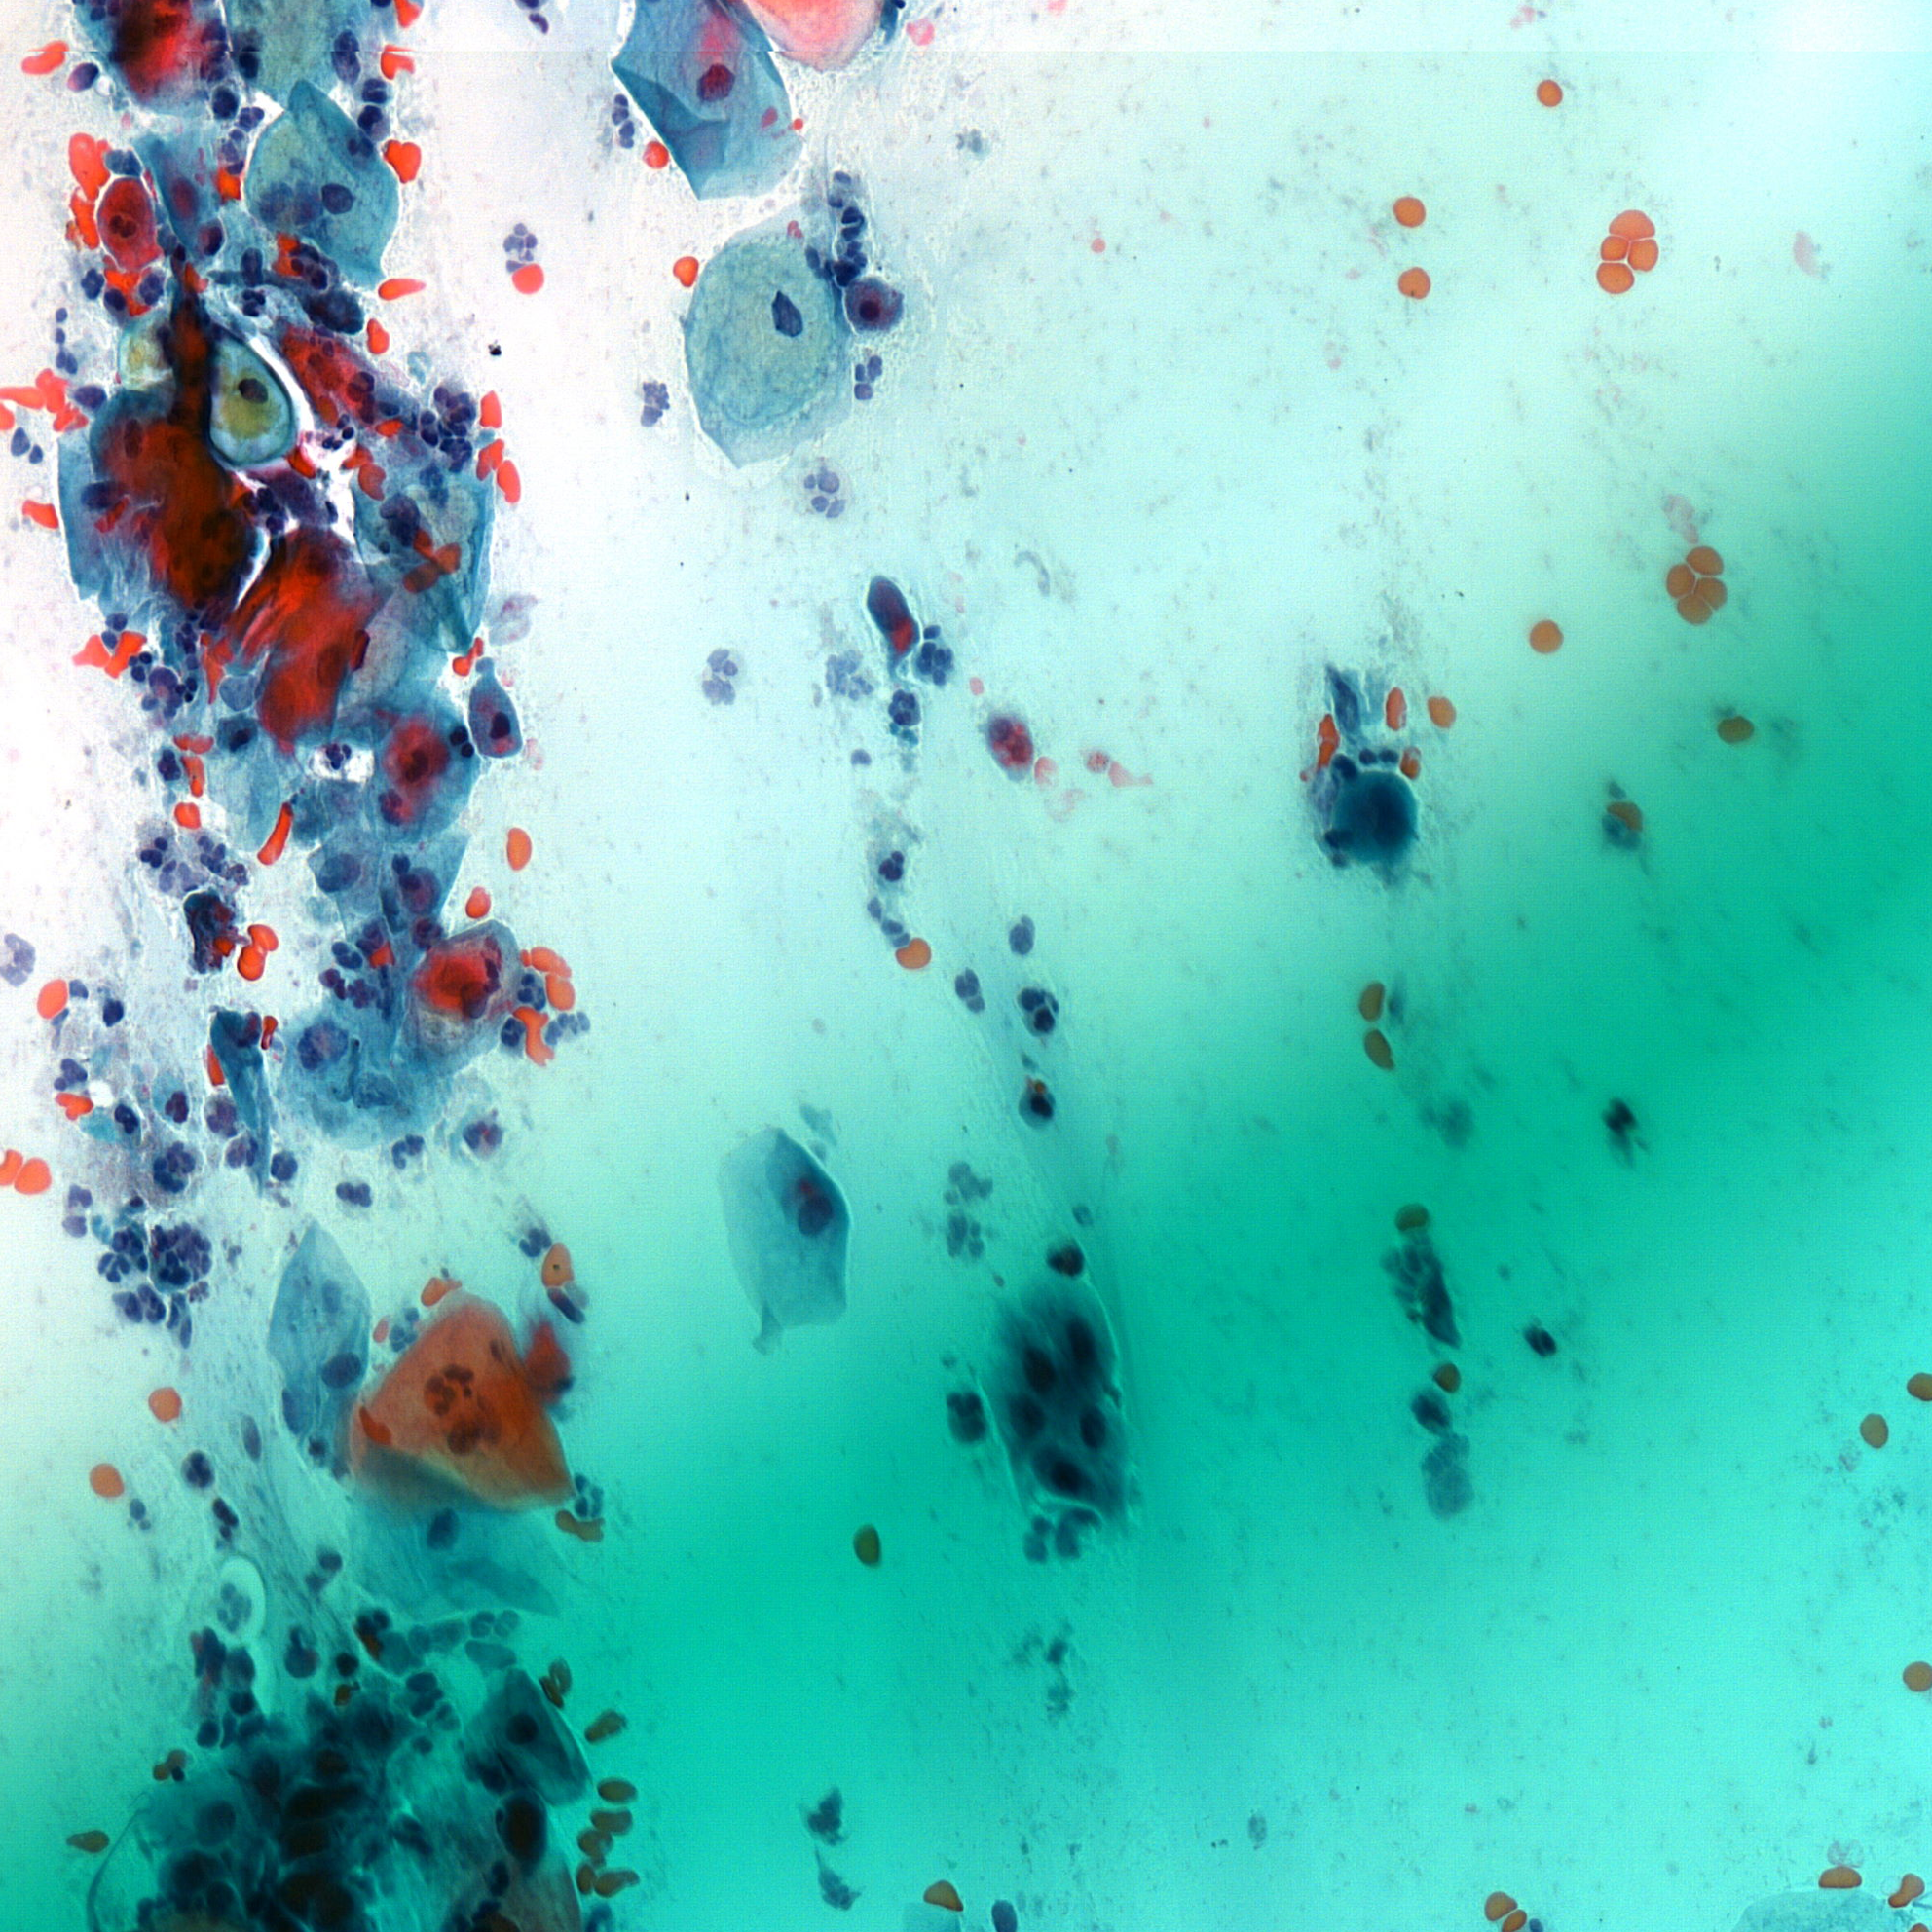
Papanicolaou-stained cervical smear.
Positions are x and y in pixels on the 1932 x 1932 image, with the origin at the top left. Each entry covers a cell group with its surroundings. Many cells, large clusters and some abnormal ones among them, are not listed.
1. Normal, NILM: x=189, y=204
2. Normal, NILM: x=320, y=204
3. Normal, NILM: x=794, y=346
4. Normal, NILM: x=332, y=354
5. Abnormal epithelial cells: x=426, y=510
6. Normal, NILM: x=122, y=514
7. Normal, NILM: x=268, y=804
8. Normal, NILM: x=370, y=850
9. Abnormal epithelial cells: x=376, y=1065
10. Normal, NILM: x=509, y=1387